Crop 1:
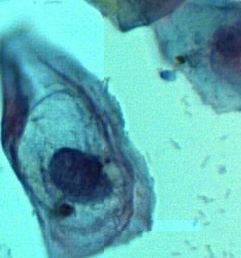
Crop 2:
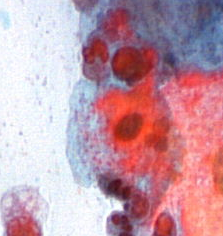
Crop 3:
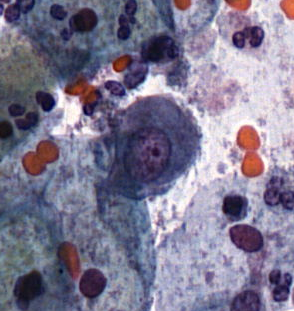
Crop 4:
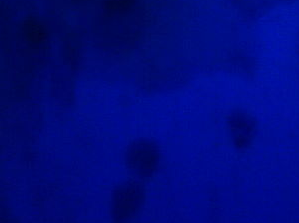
Digitized Pap smear, conventional preparation.
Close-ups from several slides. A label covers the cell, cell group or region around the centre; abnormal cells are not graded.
Crop 1: abnormal cells (epithelial cell abnormality)
Crop 2: normal, NILM
Crop 3: abnormal cells (epithelial cell abnormality)
Crop 4: not interpretable